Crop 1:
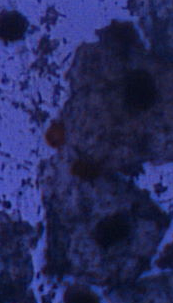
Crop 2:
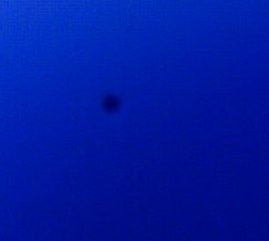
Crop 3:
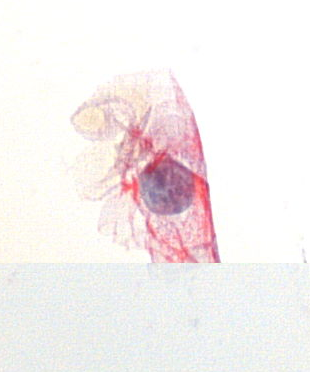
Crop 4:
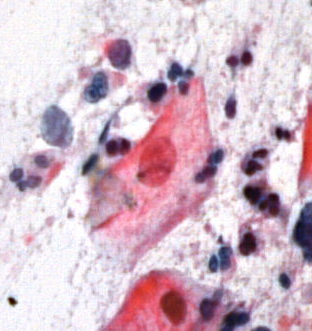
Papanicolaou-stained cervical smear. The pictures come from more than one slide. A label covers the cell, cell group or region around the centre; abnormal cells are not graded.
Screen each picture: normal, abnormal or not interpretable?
Crop 1: not interpretable
Crop 2: not interpretable
Crop 3: abnormal cells (epithelial cell abnormality)
Crop 4: abnormal cells (epithelial cell abnormality)